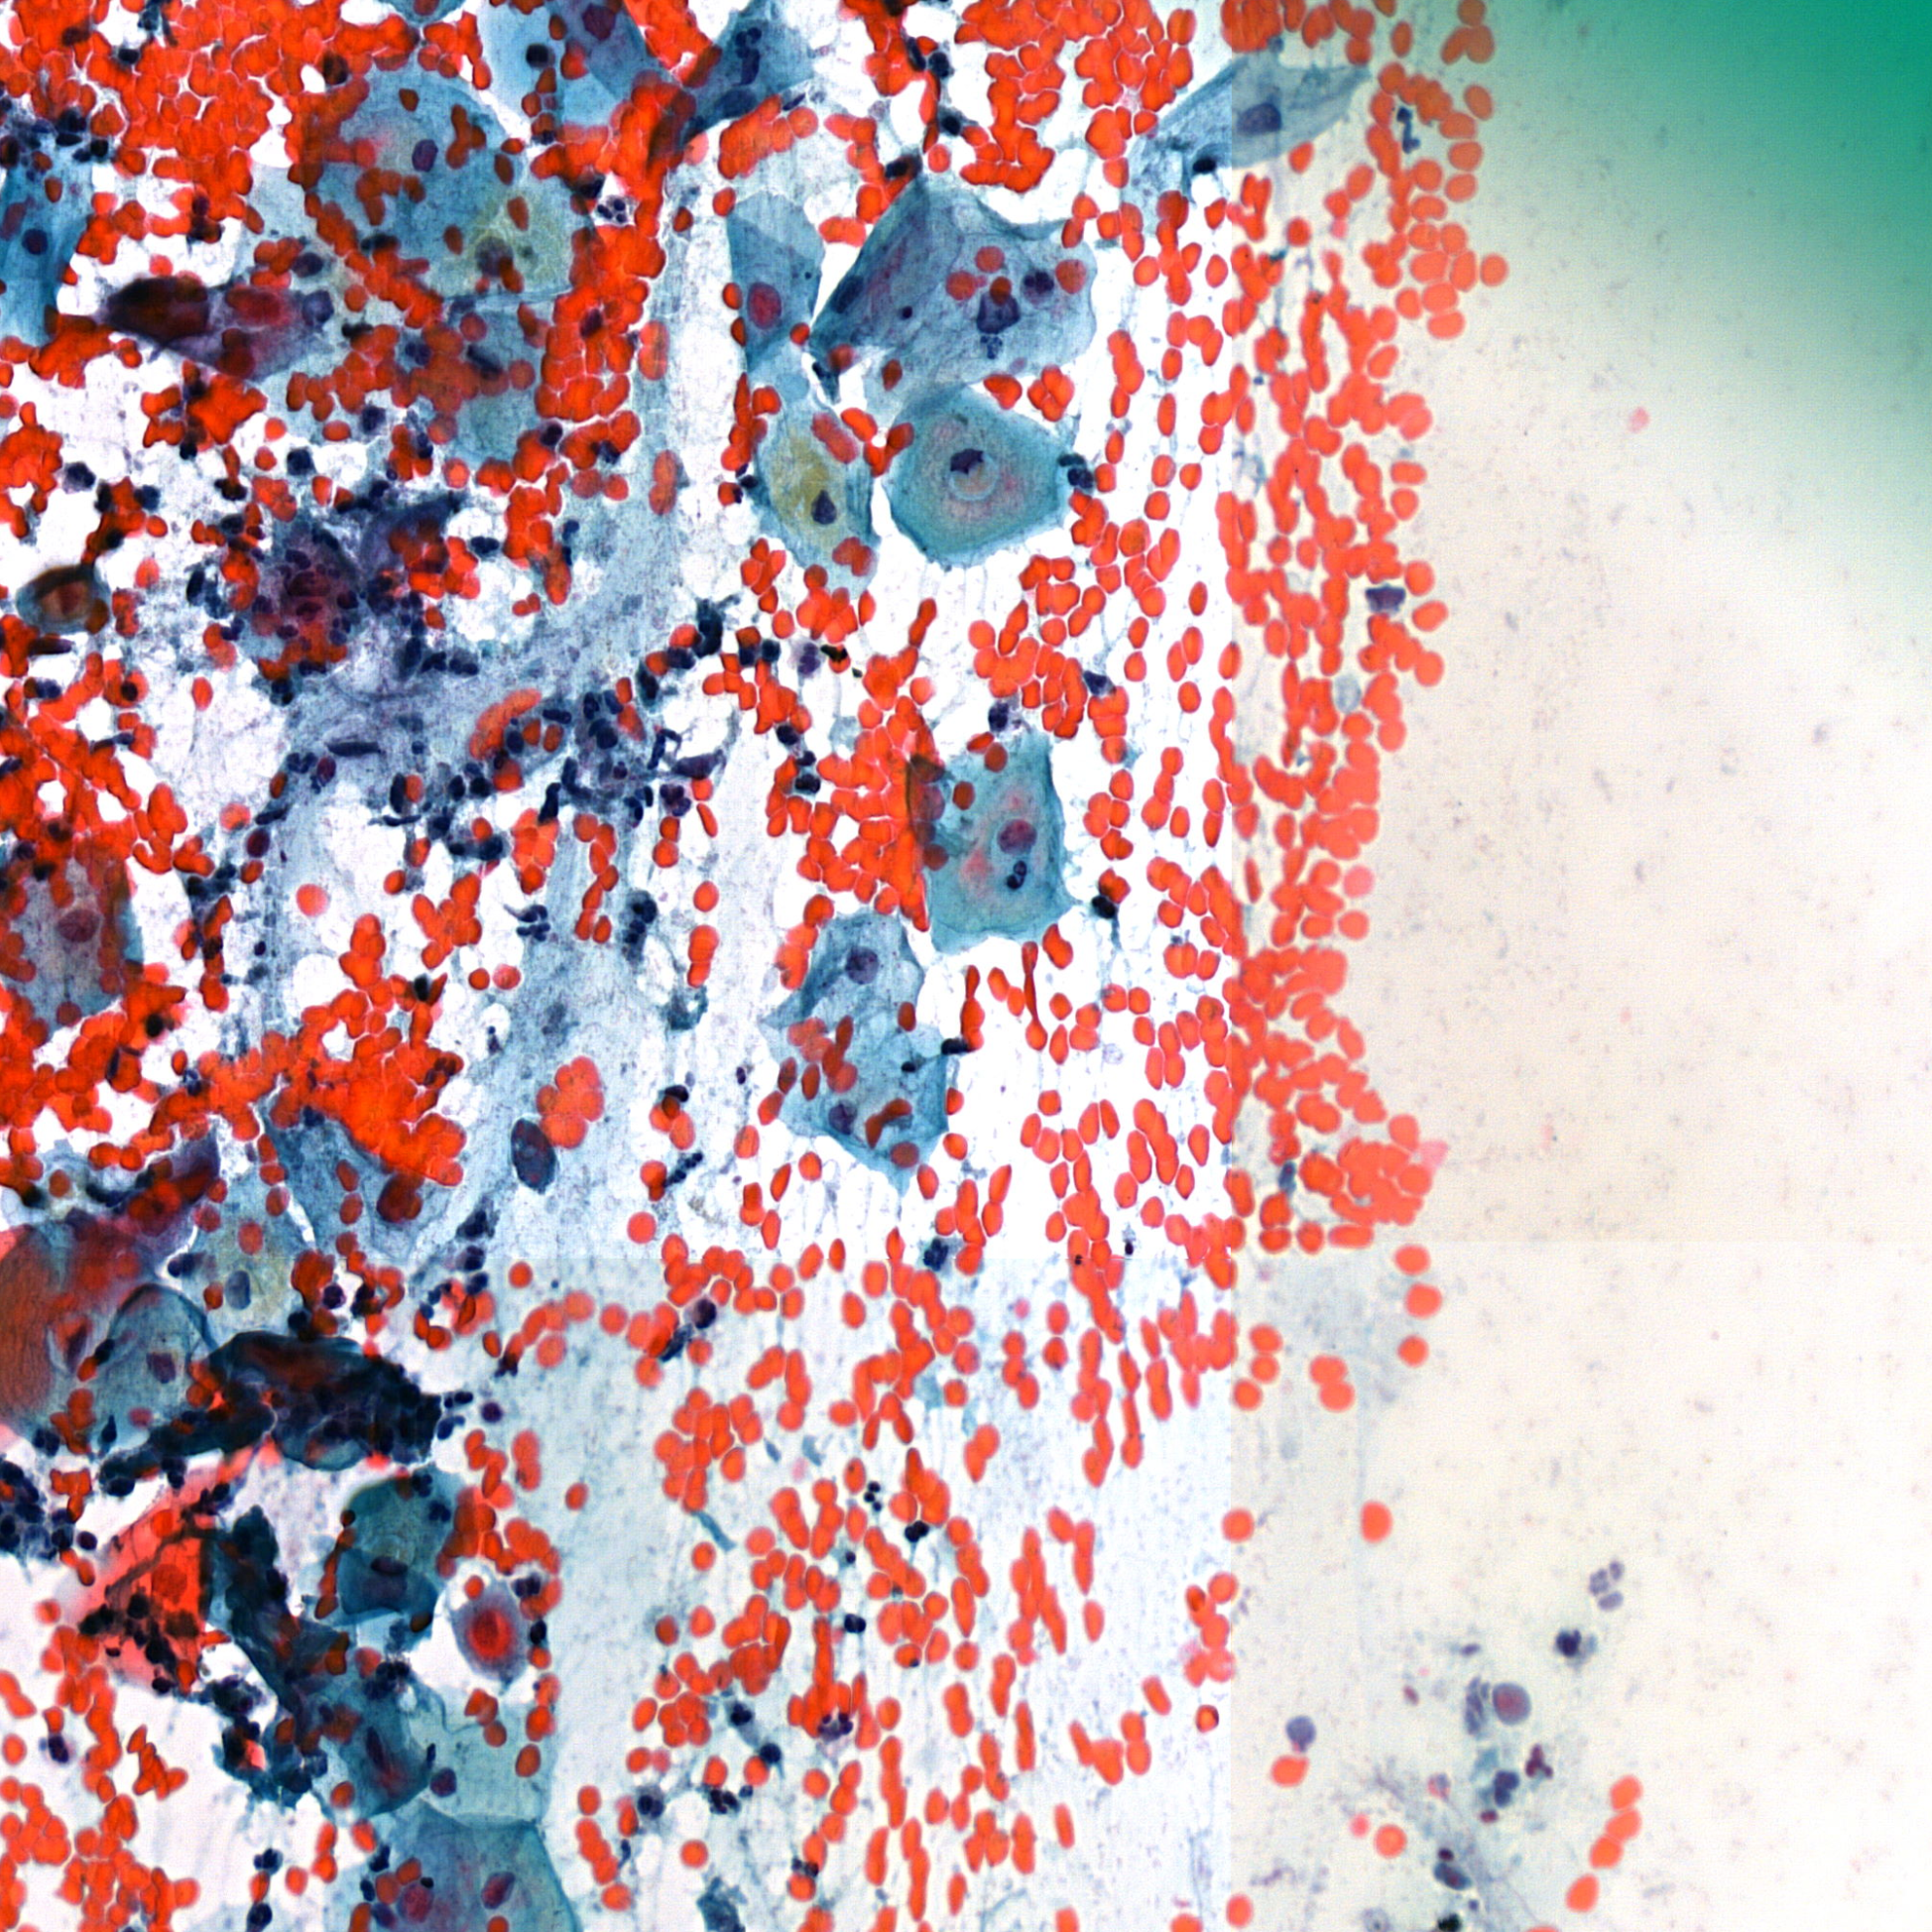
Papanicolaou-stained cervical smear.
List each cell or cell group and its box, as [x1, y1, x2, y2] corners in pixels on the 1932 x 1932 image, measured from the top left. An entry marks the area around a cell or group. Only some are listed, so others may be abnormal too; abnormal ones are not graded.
Normal, NILM at [700, 844, 1057, 1271]